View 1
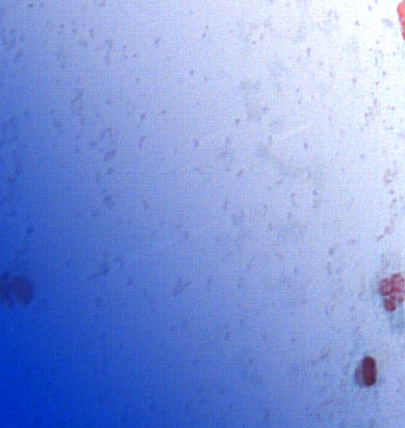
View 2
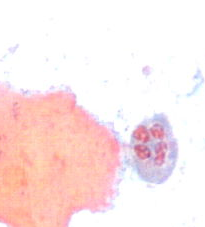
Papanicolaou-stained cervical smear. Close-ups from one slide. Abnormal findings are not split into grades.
View 1: unsuitable for assessment
View 2: unsuitable for assessment